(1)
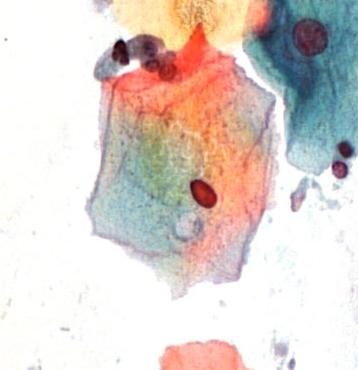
Papanicolaou-stained cervical smear.
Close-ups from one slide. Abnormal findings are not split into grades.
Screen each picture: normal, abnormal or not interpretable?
Read as normal cells (NILM).
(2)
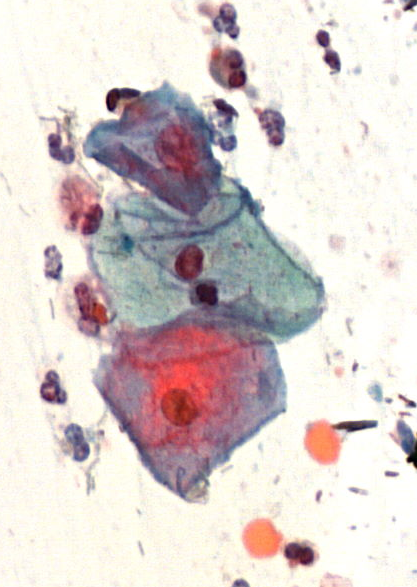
Normal cells (NILM).
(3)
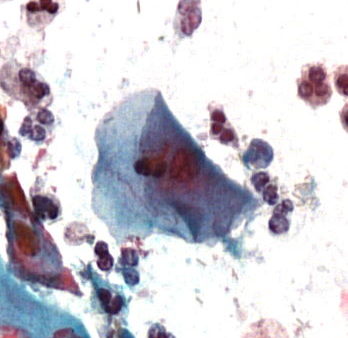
Classified as normal cells (NILM).
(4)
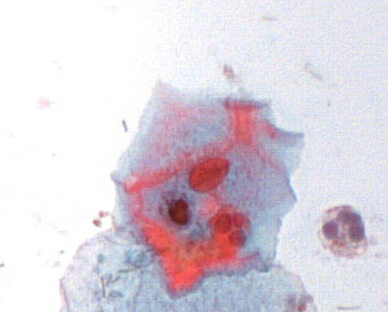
Interpretation: normal cells (NILM).
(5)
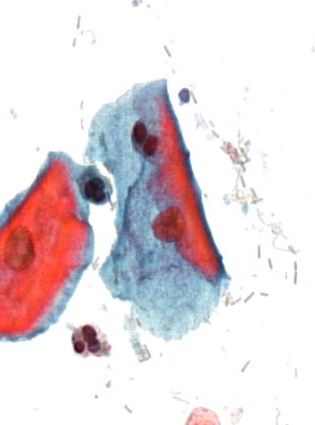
Read as normal cells (NILM).
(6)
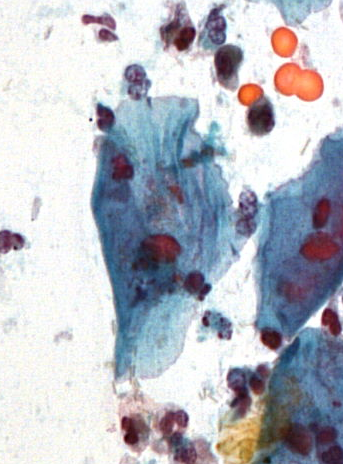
Interpretation: normal cells (NILM).